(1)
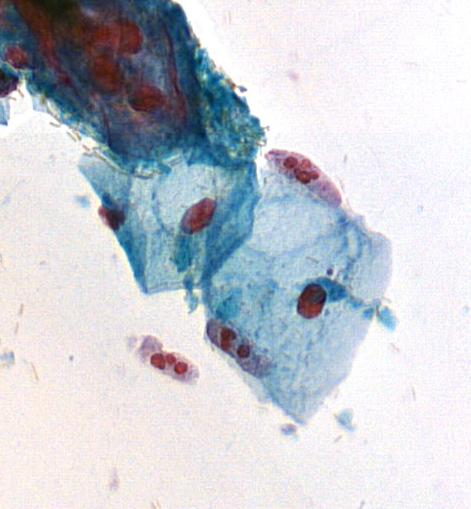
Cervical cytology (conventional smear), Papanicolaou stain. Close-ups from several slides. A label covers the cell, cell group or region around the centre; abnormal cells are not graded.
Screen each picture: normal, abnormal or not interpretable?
Interpretation: normal, NILM.
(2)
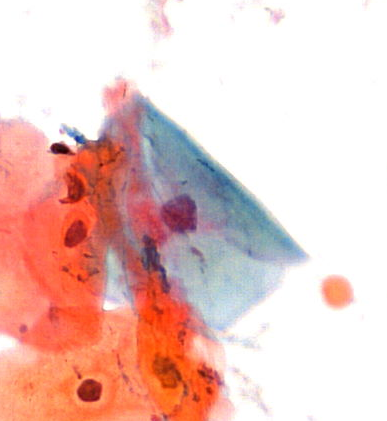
Read as normal, NILM.
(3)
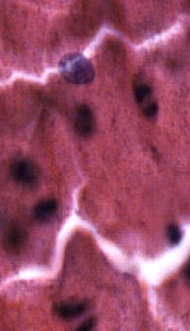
Seen here: unsuitable for assessment.